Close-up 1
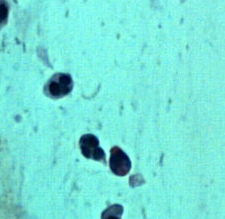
Papanicolaou-stained cervical smear.
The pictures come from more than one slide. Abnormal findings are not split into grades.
Not interpretable.
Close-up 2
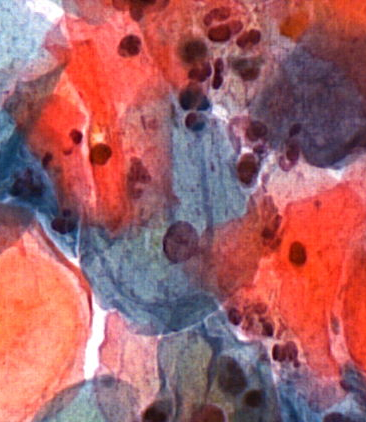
Read as normal, NILM.
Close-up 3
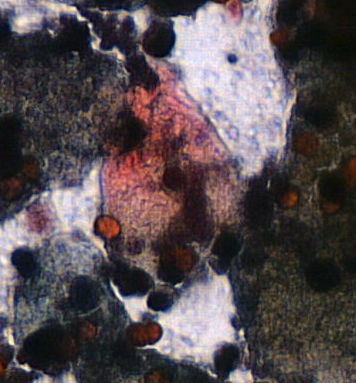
Seen here: not interpretable.
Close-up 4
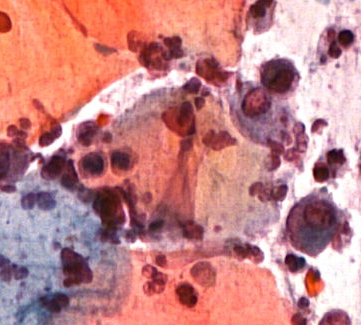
Seen here: not interpretable.
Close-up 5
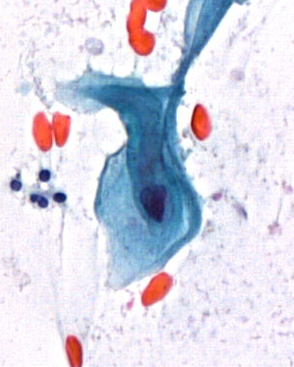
Read as abnormal cells (epithelial cell abnormality).